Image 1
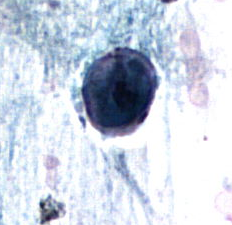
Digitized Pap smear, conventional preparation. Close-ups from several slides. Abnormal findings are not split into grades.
{"screening_result": "not interpretable"}
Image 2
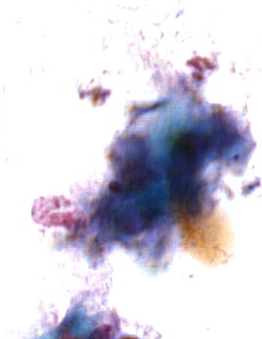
{"screening_result": "not interpretable"}
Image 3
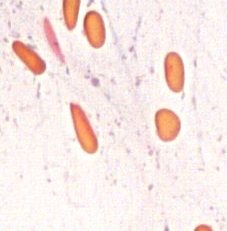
{"screening_result": "not interpretable"}